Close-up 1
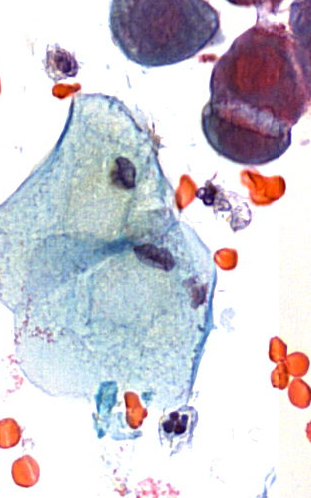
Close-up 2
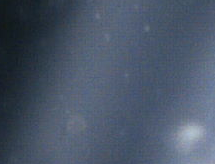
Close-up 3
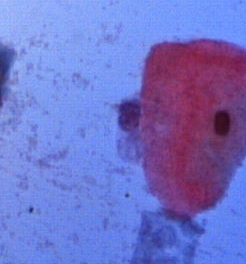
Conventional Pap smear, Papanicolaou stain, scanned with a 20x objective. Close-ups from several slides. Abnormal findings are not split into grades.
Close-up 1: abnormal cells (epithelial cell abnormality)
Close-up 2: not suitable for evaluation
Close-up 3: not suitable for evaluation